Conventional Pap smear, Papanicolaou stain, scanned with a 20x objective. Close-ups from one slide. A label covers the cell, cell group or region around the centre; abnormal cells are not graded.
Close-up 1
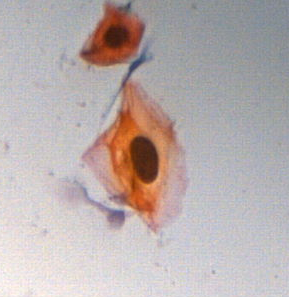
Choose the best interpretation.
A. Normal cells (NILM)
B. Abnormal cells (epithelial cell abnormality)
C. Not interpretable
B. Abnormal cells (epithelial cell abnormality)
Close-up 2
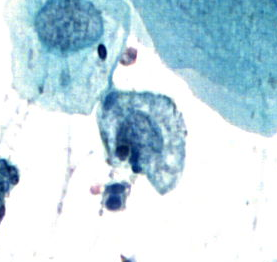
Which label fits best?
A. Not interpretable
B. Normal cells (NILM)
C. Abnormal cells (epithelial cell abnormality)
C. Abnormal cells (epithelial cell abnormality)
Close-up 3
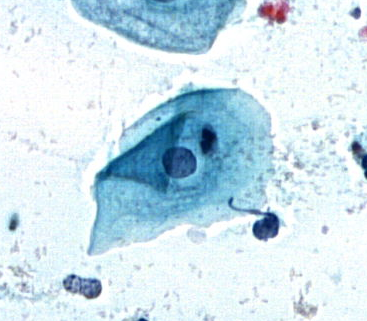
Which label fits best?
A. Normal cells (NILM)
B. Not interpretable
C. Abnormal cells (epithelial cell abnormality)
A. Normal cells (NILM)